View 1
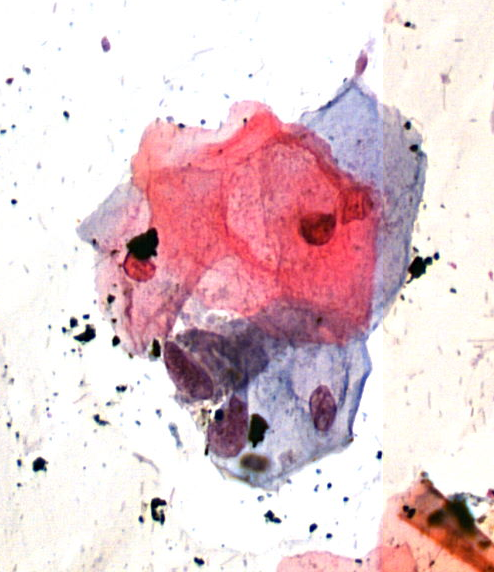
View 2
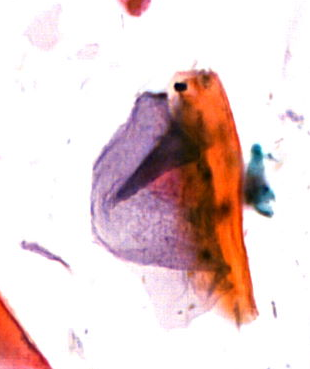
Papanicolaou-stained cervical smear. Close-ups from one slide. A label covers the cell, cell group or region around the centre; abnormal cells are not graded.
View 1: abnormal cells (epithelial cell abnormality)
View 2: not suitable for evaluation